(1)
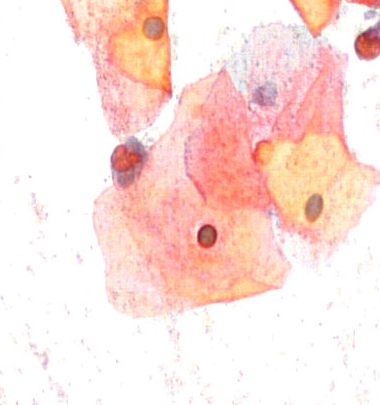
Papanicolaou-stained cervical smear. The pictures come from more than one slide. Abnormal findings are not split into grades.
Screening result: normal cells (NILM)
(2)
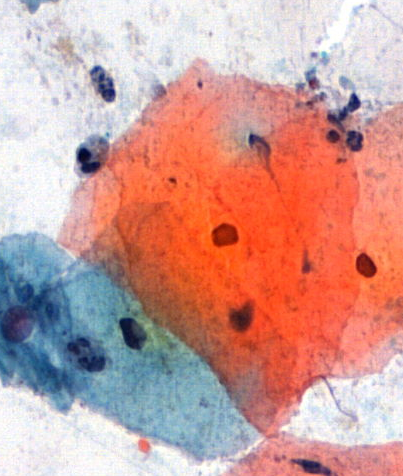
Screening result: normal cells (NILM)
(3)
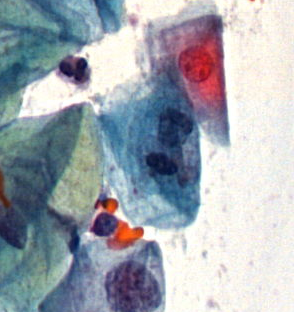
Screening result: epithelial cell abnormality
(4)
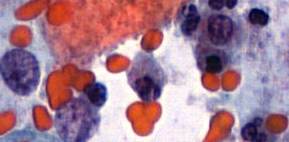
Screening result: not interpretable
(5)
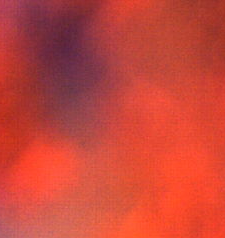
Screening result: not interpretable
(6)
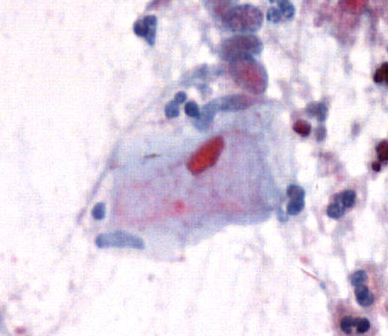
Screening result: not interpretable
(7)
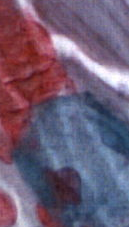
Screening result: normal cells (NILM)
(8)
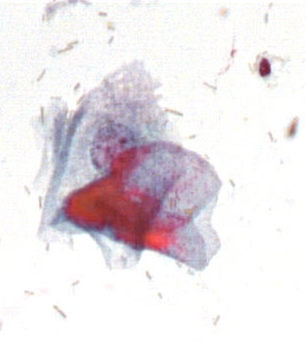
Screening result: not interpretable